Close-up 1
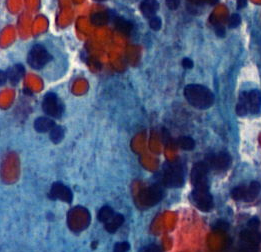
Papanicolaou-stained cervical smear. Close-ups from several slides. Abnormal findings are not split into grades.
Seen here: unsuitable for assessment.
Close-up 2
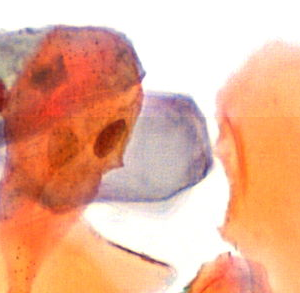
Classified as negative for intraepithelial lesion or malignancy (NILM).
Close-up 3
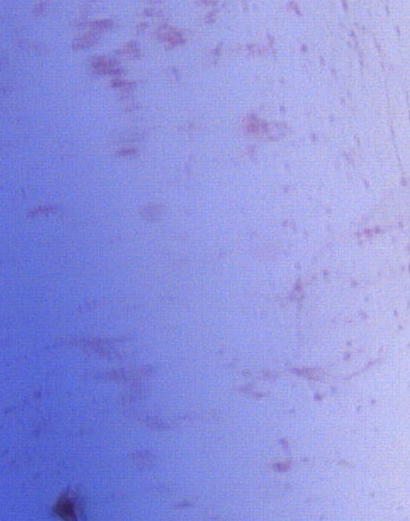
Unsuitable for assessment.
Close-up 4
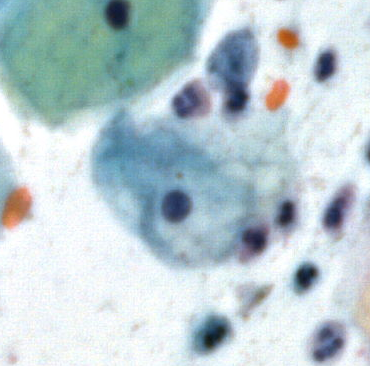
Interpretation: negative for intraepithelial lesion or malignancy (NILM).
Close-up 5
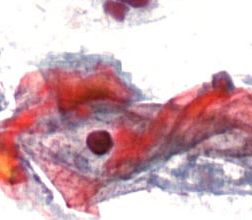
Negative for intraepithelial lesion or malignancy (NILM).
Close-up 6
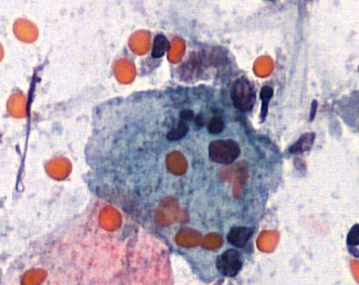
Seen here: negative for intraepithelial lesion or malignancy (NILM).